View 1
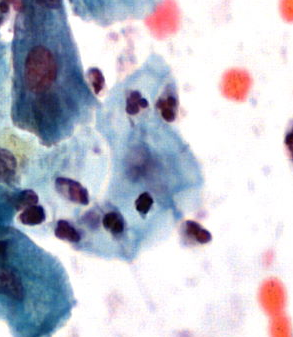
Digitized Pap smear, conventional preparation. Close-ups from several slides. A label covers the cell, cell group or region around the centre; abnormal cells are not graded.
Screening result: negative for intraepithelial lesion or malignancy (NILM)
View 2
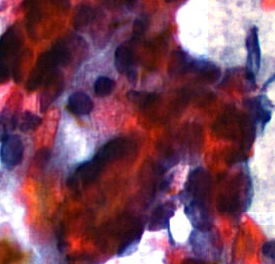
Screening result: epithelial cell abnormality
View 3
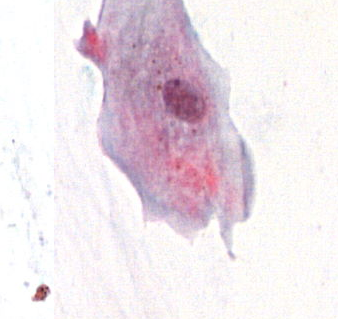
Screening result: negative for intraepithelial lesion or malignancy (NILM)
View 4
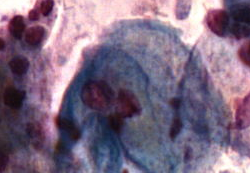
Screening result: negative for intraepithelial lesion or malignancy (NILM)
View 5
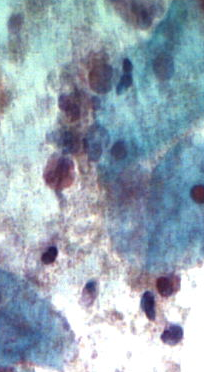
Screening result: not suitable for evaluation
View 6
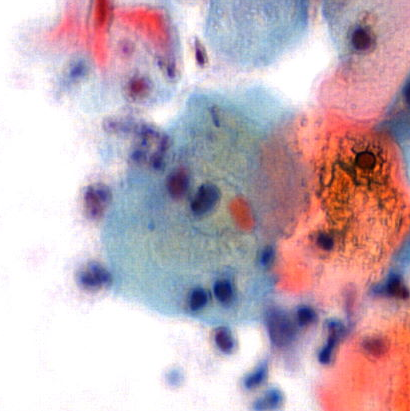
Screening result: not suitable for evaluation
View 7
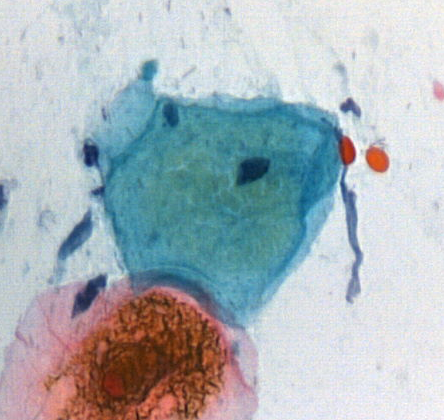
Screening result: negative for intraepithelial lesion or malignancy (NILM)
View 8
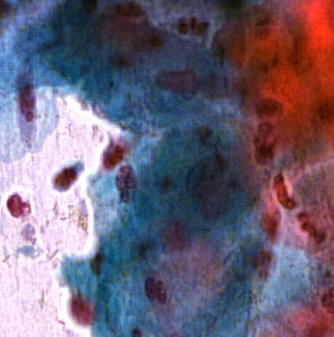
Screening result: negative for intraepithelial lesion or malignancy (NILM)